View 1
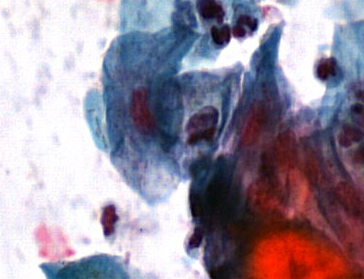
Digitized Pap smear, conventional preparation.
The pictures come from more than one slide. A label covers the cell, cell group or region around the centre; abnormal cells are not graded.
Seen here: normal, NILM.
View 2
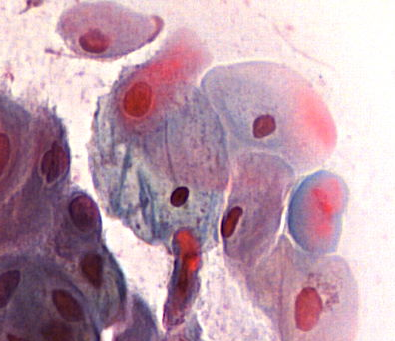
Seen here: epithelial cell abnormality.
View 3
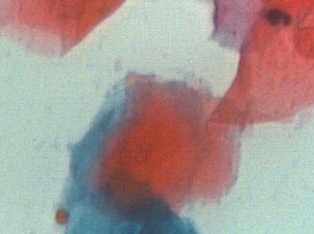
Not interpretable.
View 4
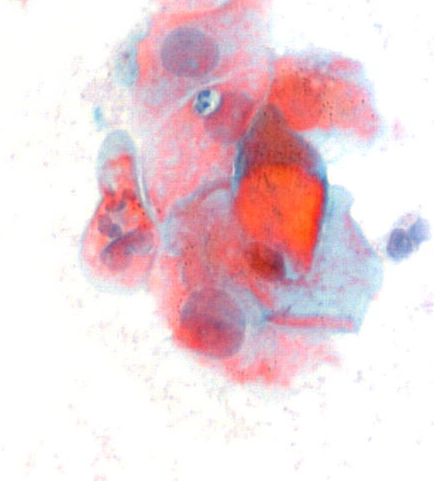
Classified as normal, NILM.
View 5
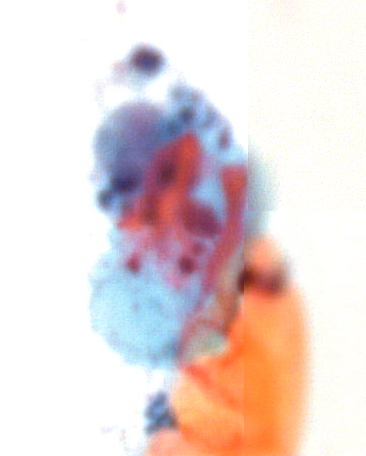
Classified as not interpretable.